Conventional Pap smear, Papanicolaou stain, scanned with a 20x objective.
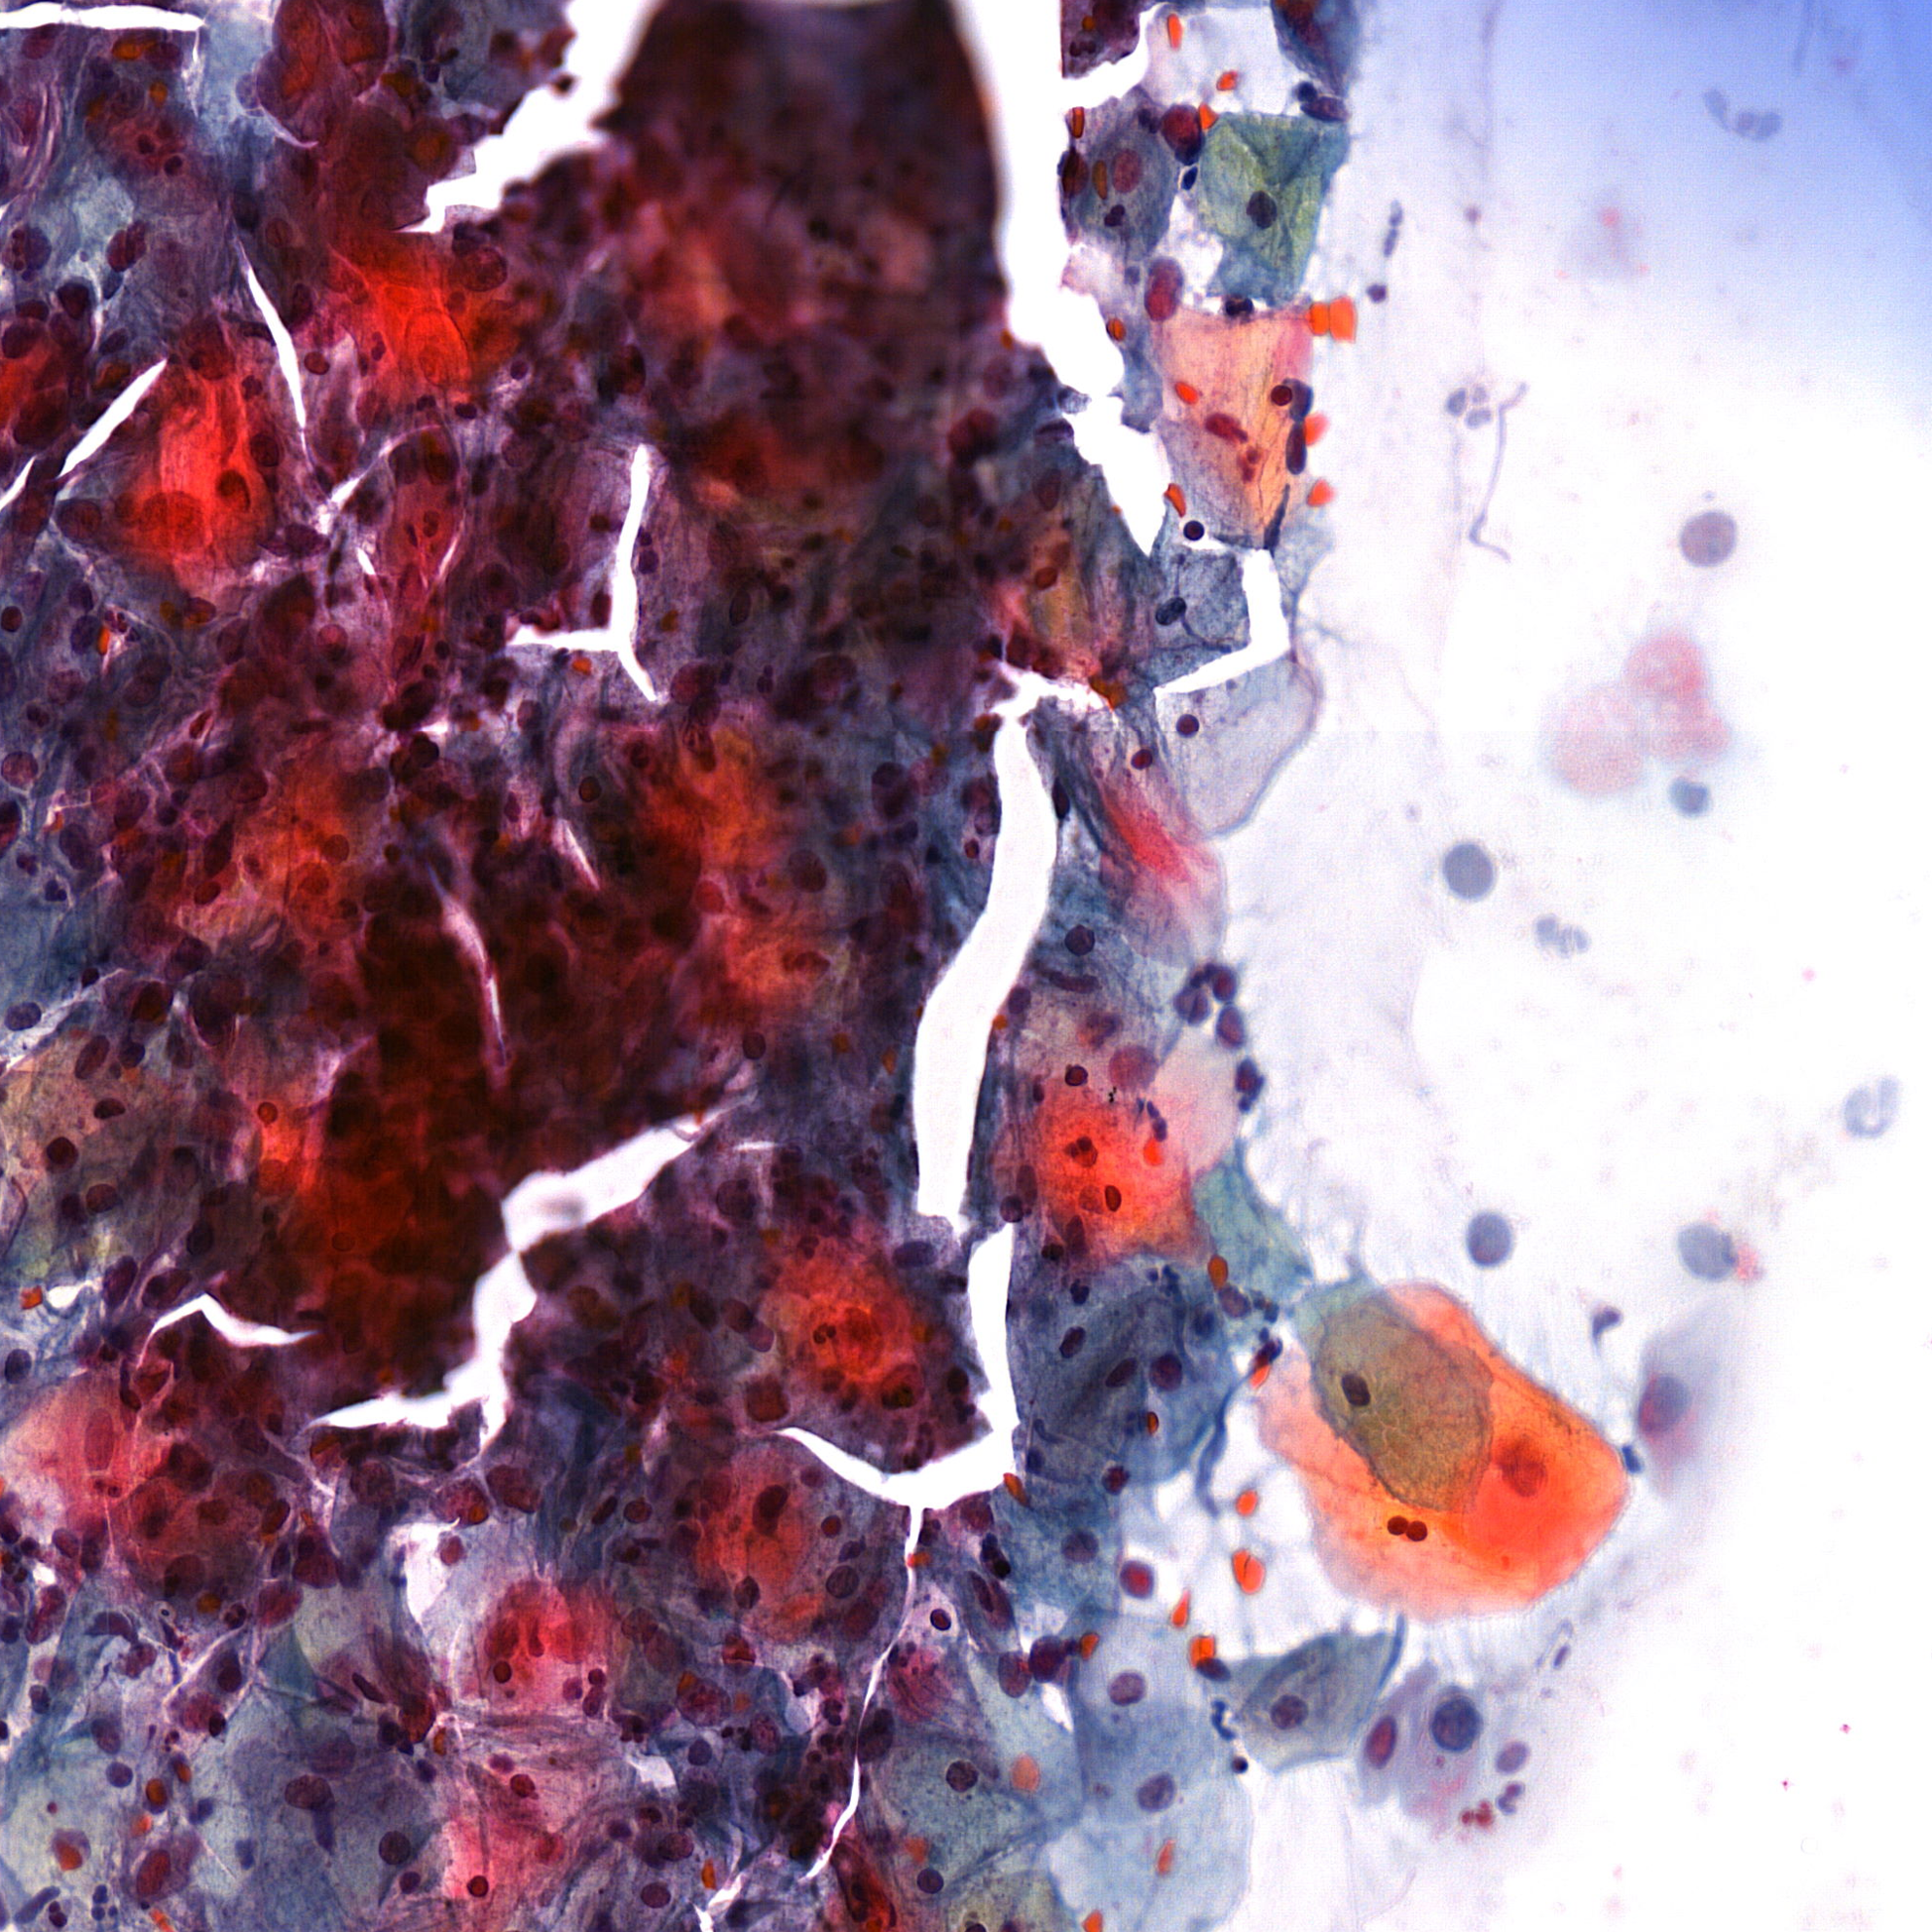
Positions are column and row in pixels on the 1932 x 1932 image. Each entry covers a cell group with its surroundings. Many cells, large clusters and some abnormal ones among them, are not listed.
- column 1323, row 147: normal cells (NILM)
- column 1130, row 175: normal cells (NILM)
- column 33, row 394: epithelial cell abnormality
- column 206, row 464: epithelial cell abnormality
- column 1153, row 622: normal cells (NILM)
- column 19, row 1194: normal cells (NILM)
- column 846, row 1292: epithelial cell abnormality
- column 788, row 1545: normal cells (NILM)
- column 1051, row 1552: normal cells (NILM)